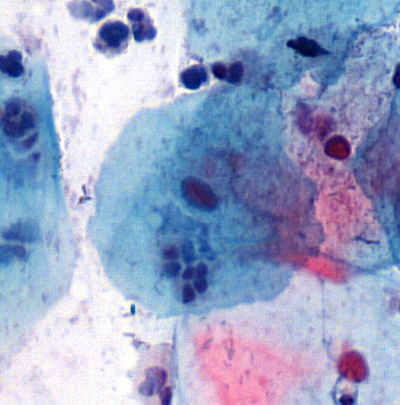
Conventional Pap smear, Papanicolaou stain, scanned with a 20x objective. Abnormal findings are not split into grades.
{"screening_result": "normal cells (NILM)"}